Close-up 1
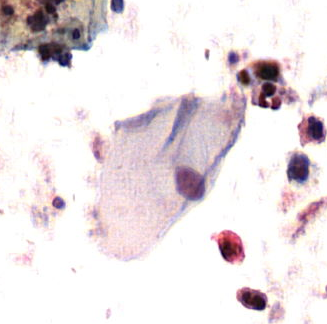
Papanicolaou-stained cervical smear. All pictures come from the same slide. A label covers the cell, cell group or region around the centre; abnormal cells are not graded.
Classified as normal, NILM.
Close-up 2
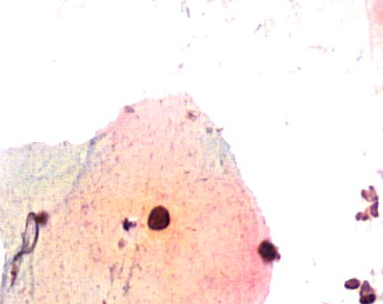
Normal, NILM.